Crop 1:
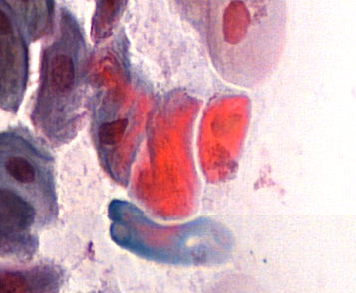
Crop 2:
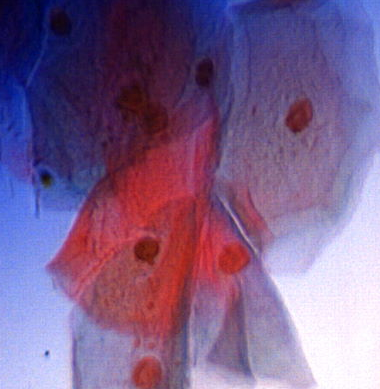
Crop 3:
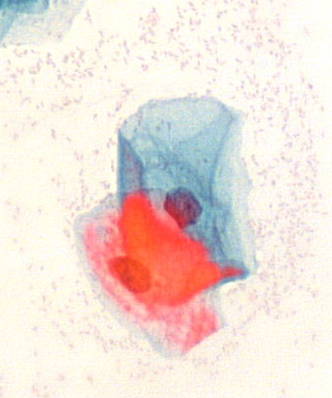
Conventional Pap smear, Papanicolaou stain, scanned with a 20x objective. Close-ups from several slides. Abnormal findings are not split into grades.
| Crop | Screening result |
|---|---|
| 1 | abnormal cells (epithelial cell abnormality) |
| 2 | normal cells (NILM) |
| 3 | abnormal cells (epithelial cell abnormality) |